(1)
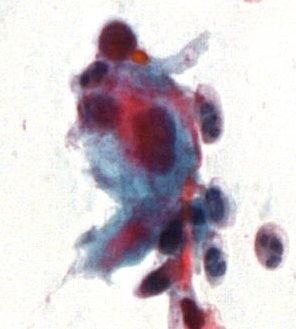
Cervical cytology (conventional smear), Papanicolaou stain.
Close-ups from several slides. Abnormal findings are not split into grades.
Screening result: not suitable for evaluation
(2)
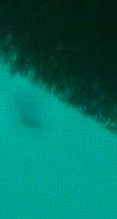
Screening result: not suitable for evaluation
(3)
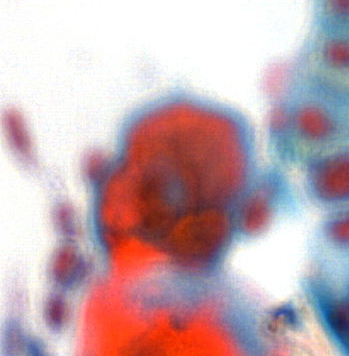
Screening result: not suitable for evaluation
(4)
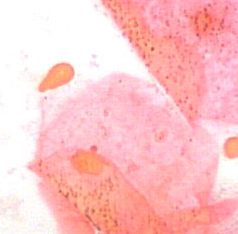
Screening result: not suitable for evaluation
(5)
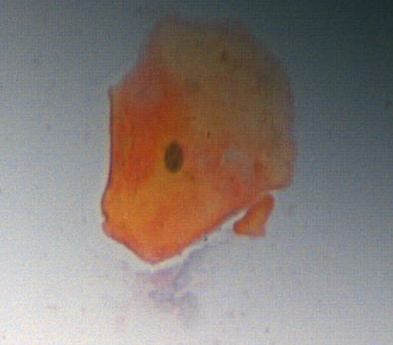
Screening result: negative for intraepithelial lesion or malignancy (NILM)
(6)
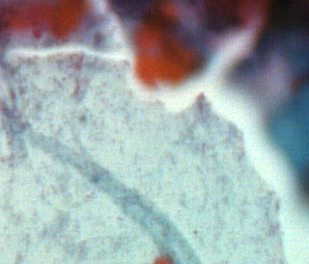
Screening result: not suitable for evaluation
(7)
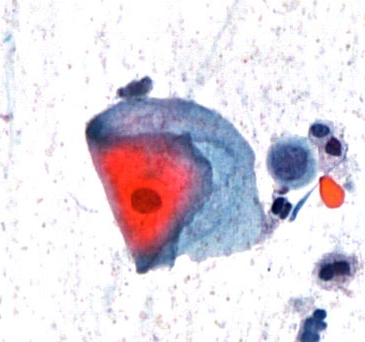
Screening result: negative for intraepithelial lesion or malignancy (NILM)
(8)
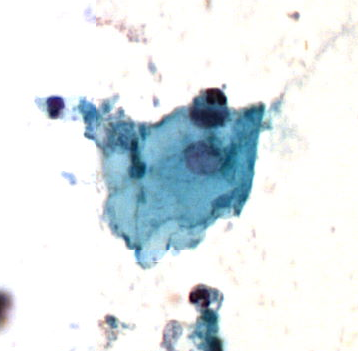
Screening result: negative for intraepithelial lesion or malignancy (NILM)